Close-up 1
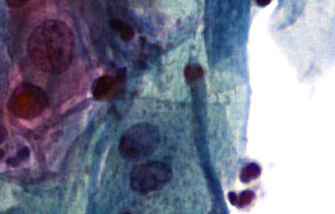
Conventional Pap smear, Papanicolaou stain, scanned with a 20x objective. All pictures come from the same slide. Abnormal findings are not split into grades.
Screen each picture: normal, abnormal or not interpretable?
Classified as abnormal cells (epithelial cell abnormality).
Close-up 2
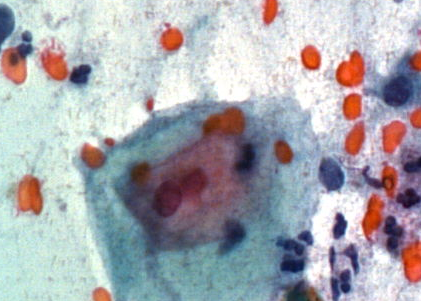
No epithelial abnormality (NILM).
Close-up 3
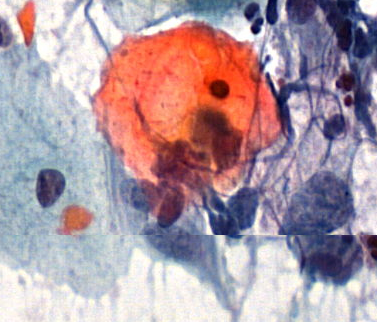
Interpretation: no epithelial abnormality (NILM).
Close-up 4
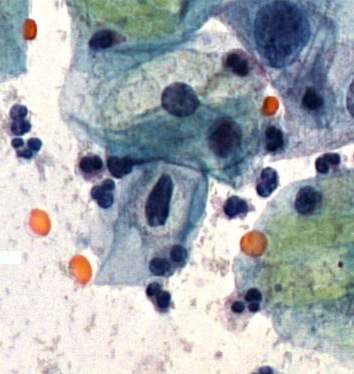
Interpretation: abnormal cells (epithelial cell abnormality).